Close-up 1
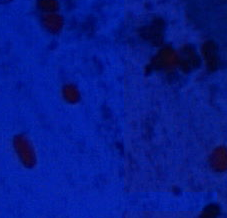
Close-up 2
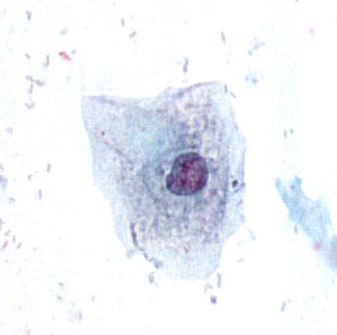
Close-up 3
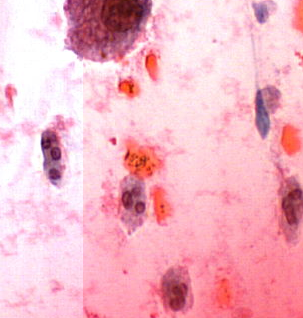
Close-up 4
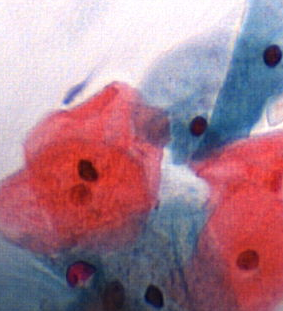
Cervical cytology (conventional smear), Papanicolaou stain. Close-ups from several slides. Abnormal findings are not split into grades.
{"close-up_1": "not interpretable", "close-up_2": "abnormal cells (epithelial cell abnormality)", "close-up_3": "not interpretable", "close-up_4": "normal cells (NILM)"}